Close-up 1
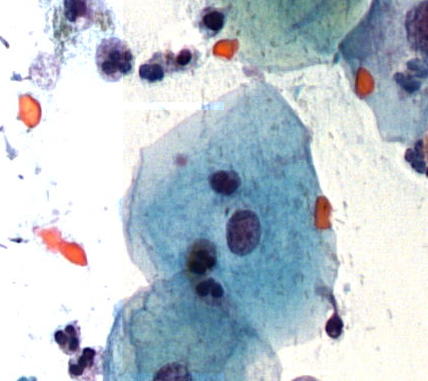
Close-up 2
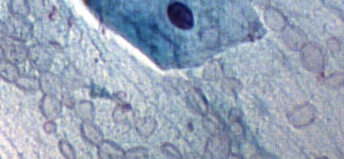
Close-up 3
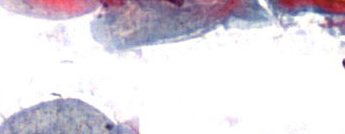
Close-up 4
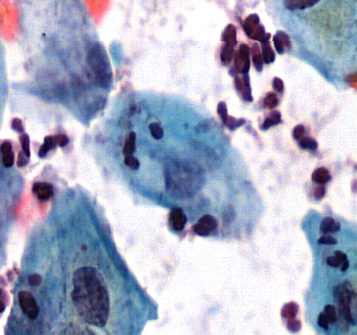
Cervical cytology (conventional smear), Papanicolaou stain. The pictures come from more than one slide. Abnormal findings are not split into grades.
{"close-up_1": "normal cells (NILM)", "close-up_2": "not interpretable", "close-up_3": "not interpretable", "close-up_4": "abnormal cells (epithelial cell abnormality)"}